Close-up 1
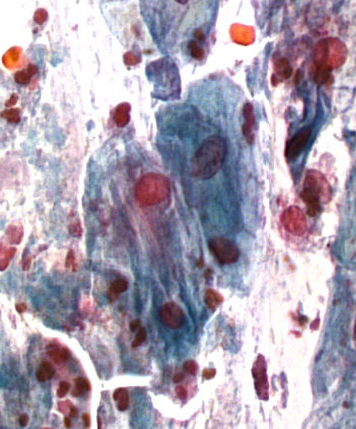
Cervical cytology (conventional smear), Papanicolaou stain.
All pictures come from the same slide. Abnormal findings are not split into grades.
{"screening_result": "normal cells (NILM)"}
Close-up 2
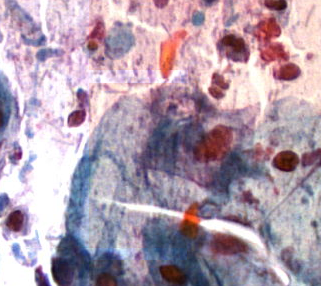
{"screening_result": "abnormal cells (epithelial cell abnormality)"}